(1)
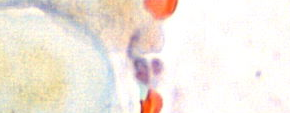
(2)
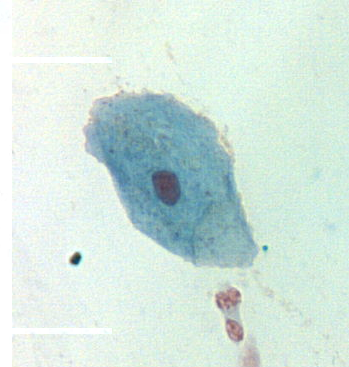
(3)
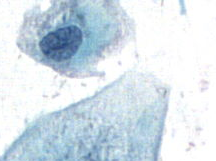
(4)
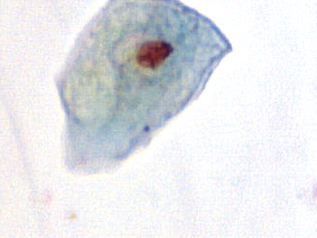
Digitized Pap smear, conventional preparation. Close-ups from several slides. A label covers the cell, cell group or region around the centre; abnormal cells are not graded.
{"image_1": "not interpretable", "image_2": "normal cells (NILM)", "image_3": "normal cells (NILM)", "image_4": "normal cells (NILM)"}